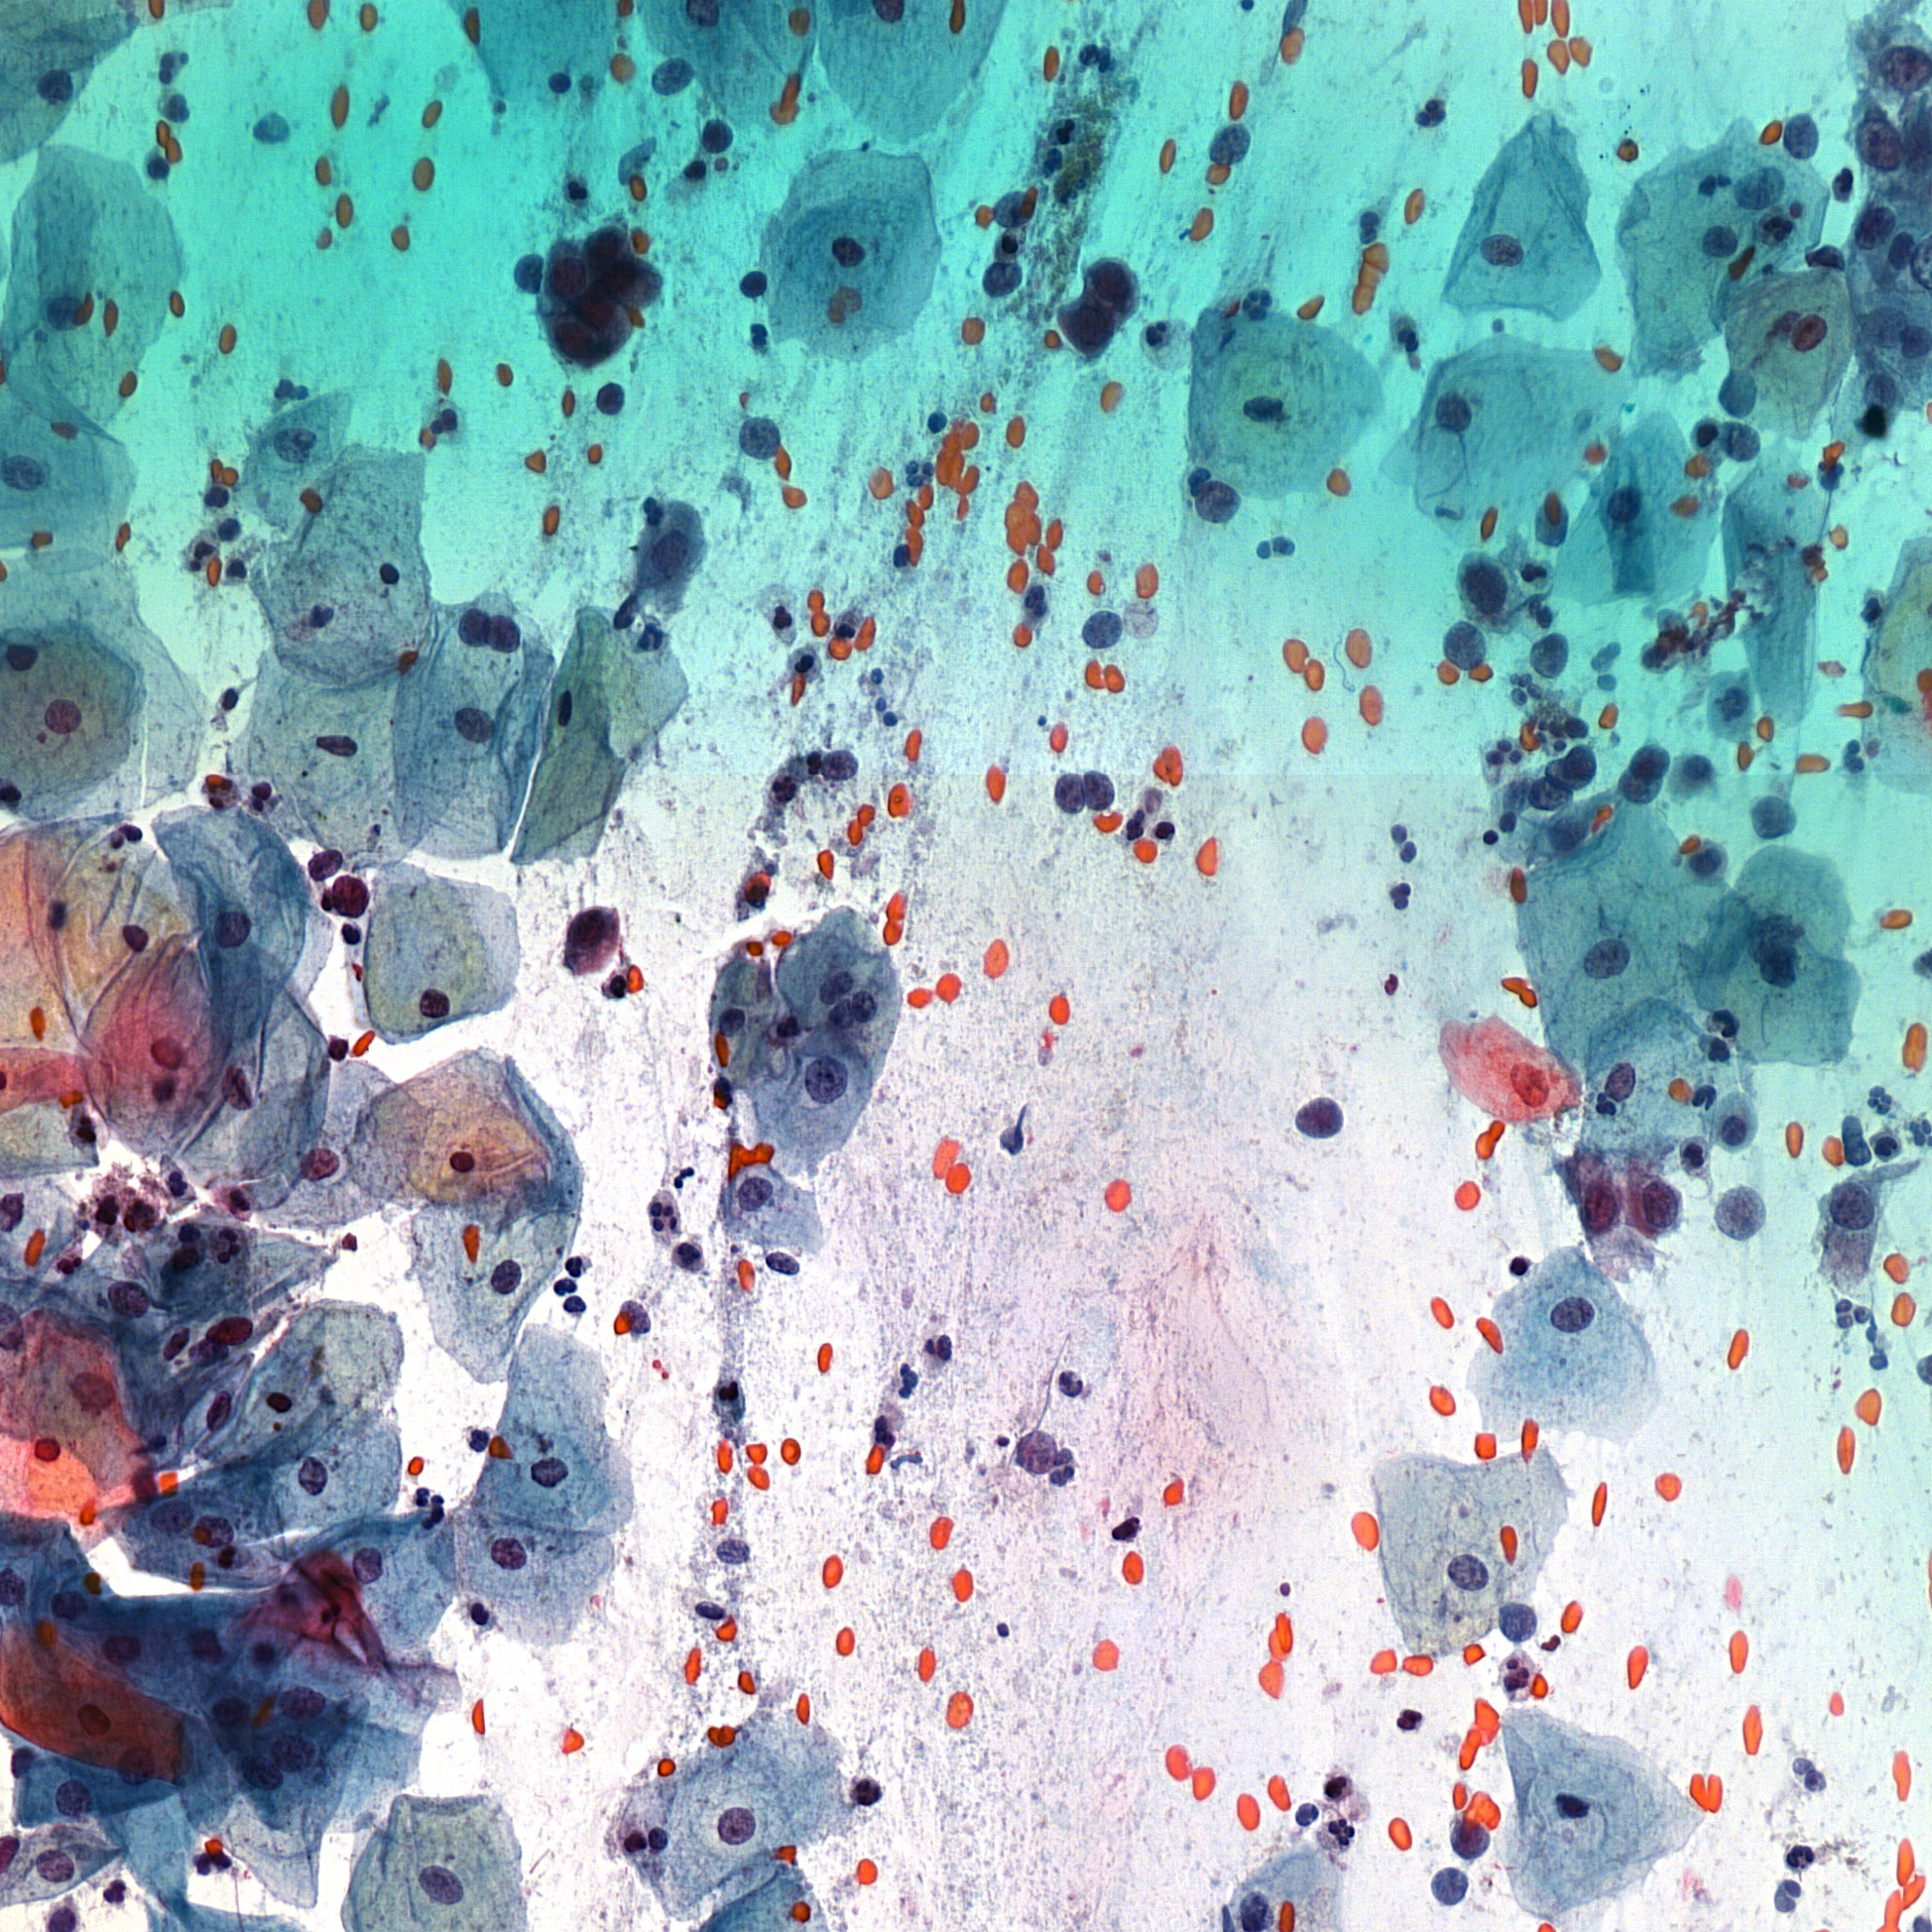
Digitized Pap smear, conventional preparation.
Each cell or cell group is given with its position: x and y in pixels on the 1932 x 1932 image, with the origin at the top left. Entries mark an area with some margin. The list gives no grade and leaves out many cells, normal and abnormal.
Epithelial cell abnormality: x=1907, y=30
Normal cells (NILM): x=64, y=81; x=120, y=726; x=435, y=959; x=772, y=1222; x=1468, y=1553; x=133, y=1738; x=1585, y=1783; x=743, y=1793; x=432, y=1869